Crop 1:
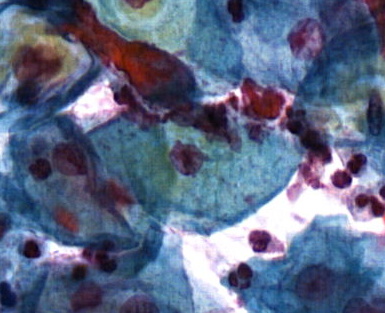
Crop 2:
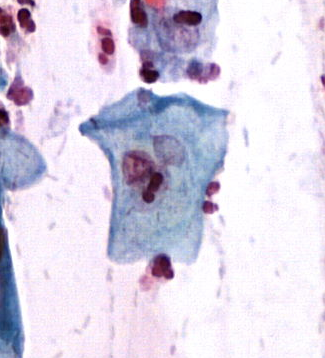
Conventional Pap smear, Papanicolaou stain, scanned with a 20x objective.
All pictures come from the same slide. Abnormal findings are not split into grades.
Crop 1: normal, NILM
Crop 2: normal, NILM